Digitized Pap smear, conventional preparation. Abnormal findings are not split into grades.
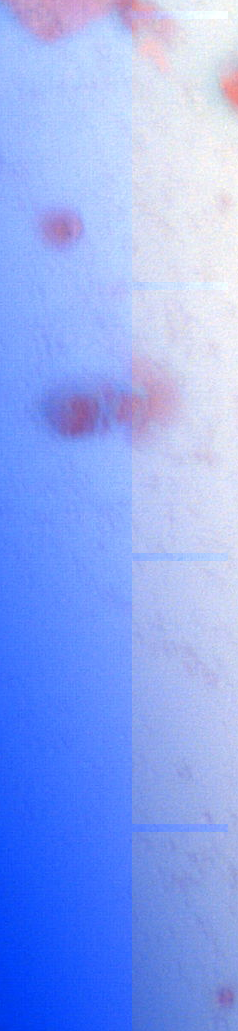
Seen here: not interpretable.